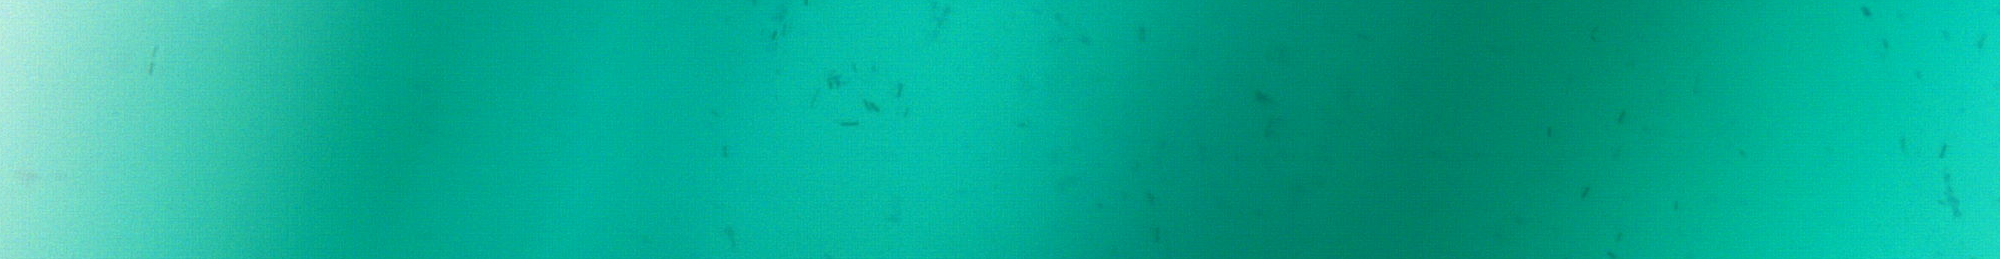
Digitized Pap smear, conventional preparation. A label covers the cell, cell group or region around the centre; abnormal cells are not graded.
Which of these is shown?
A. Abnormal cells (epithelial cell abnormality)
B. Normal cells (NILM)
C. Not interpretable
C. Not interpretable